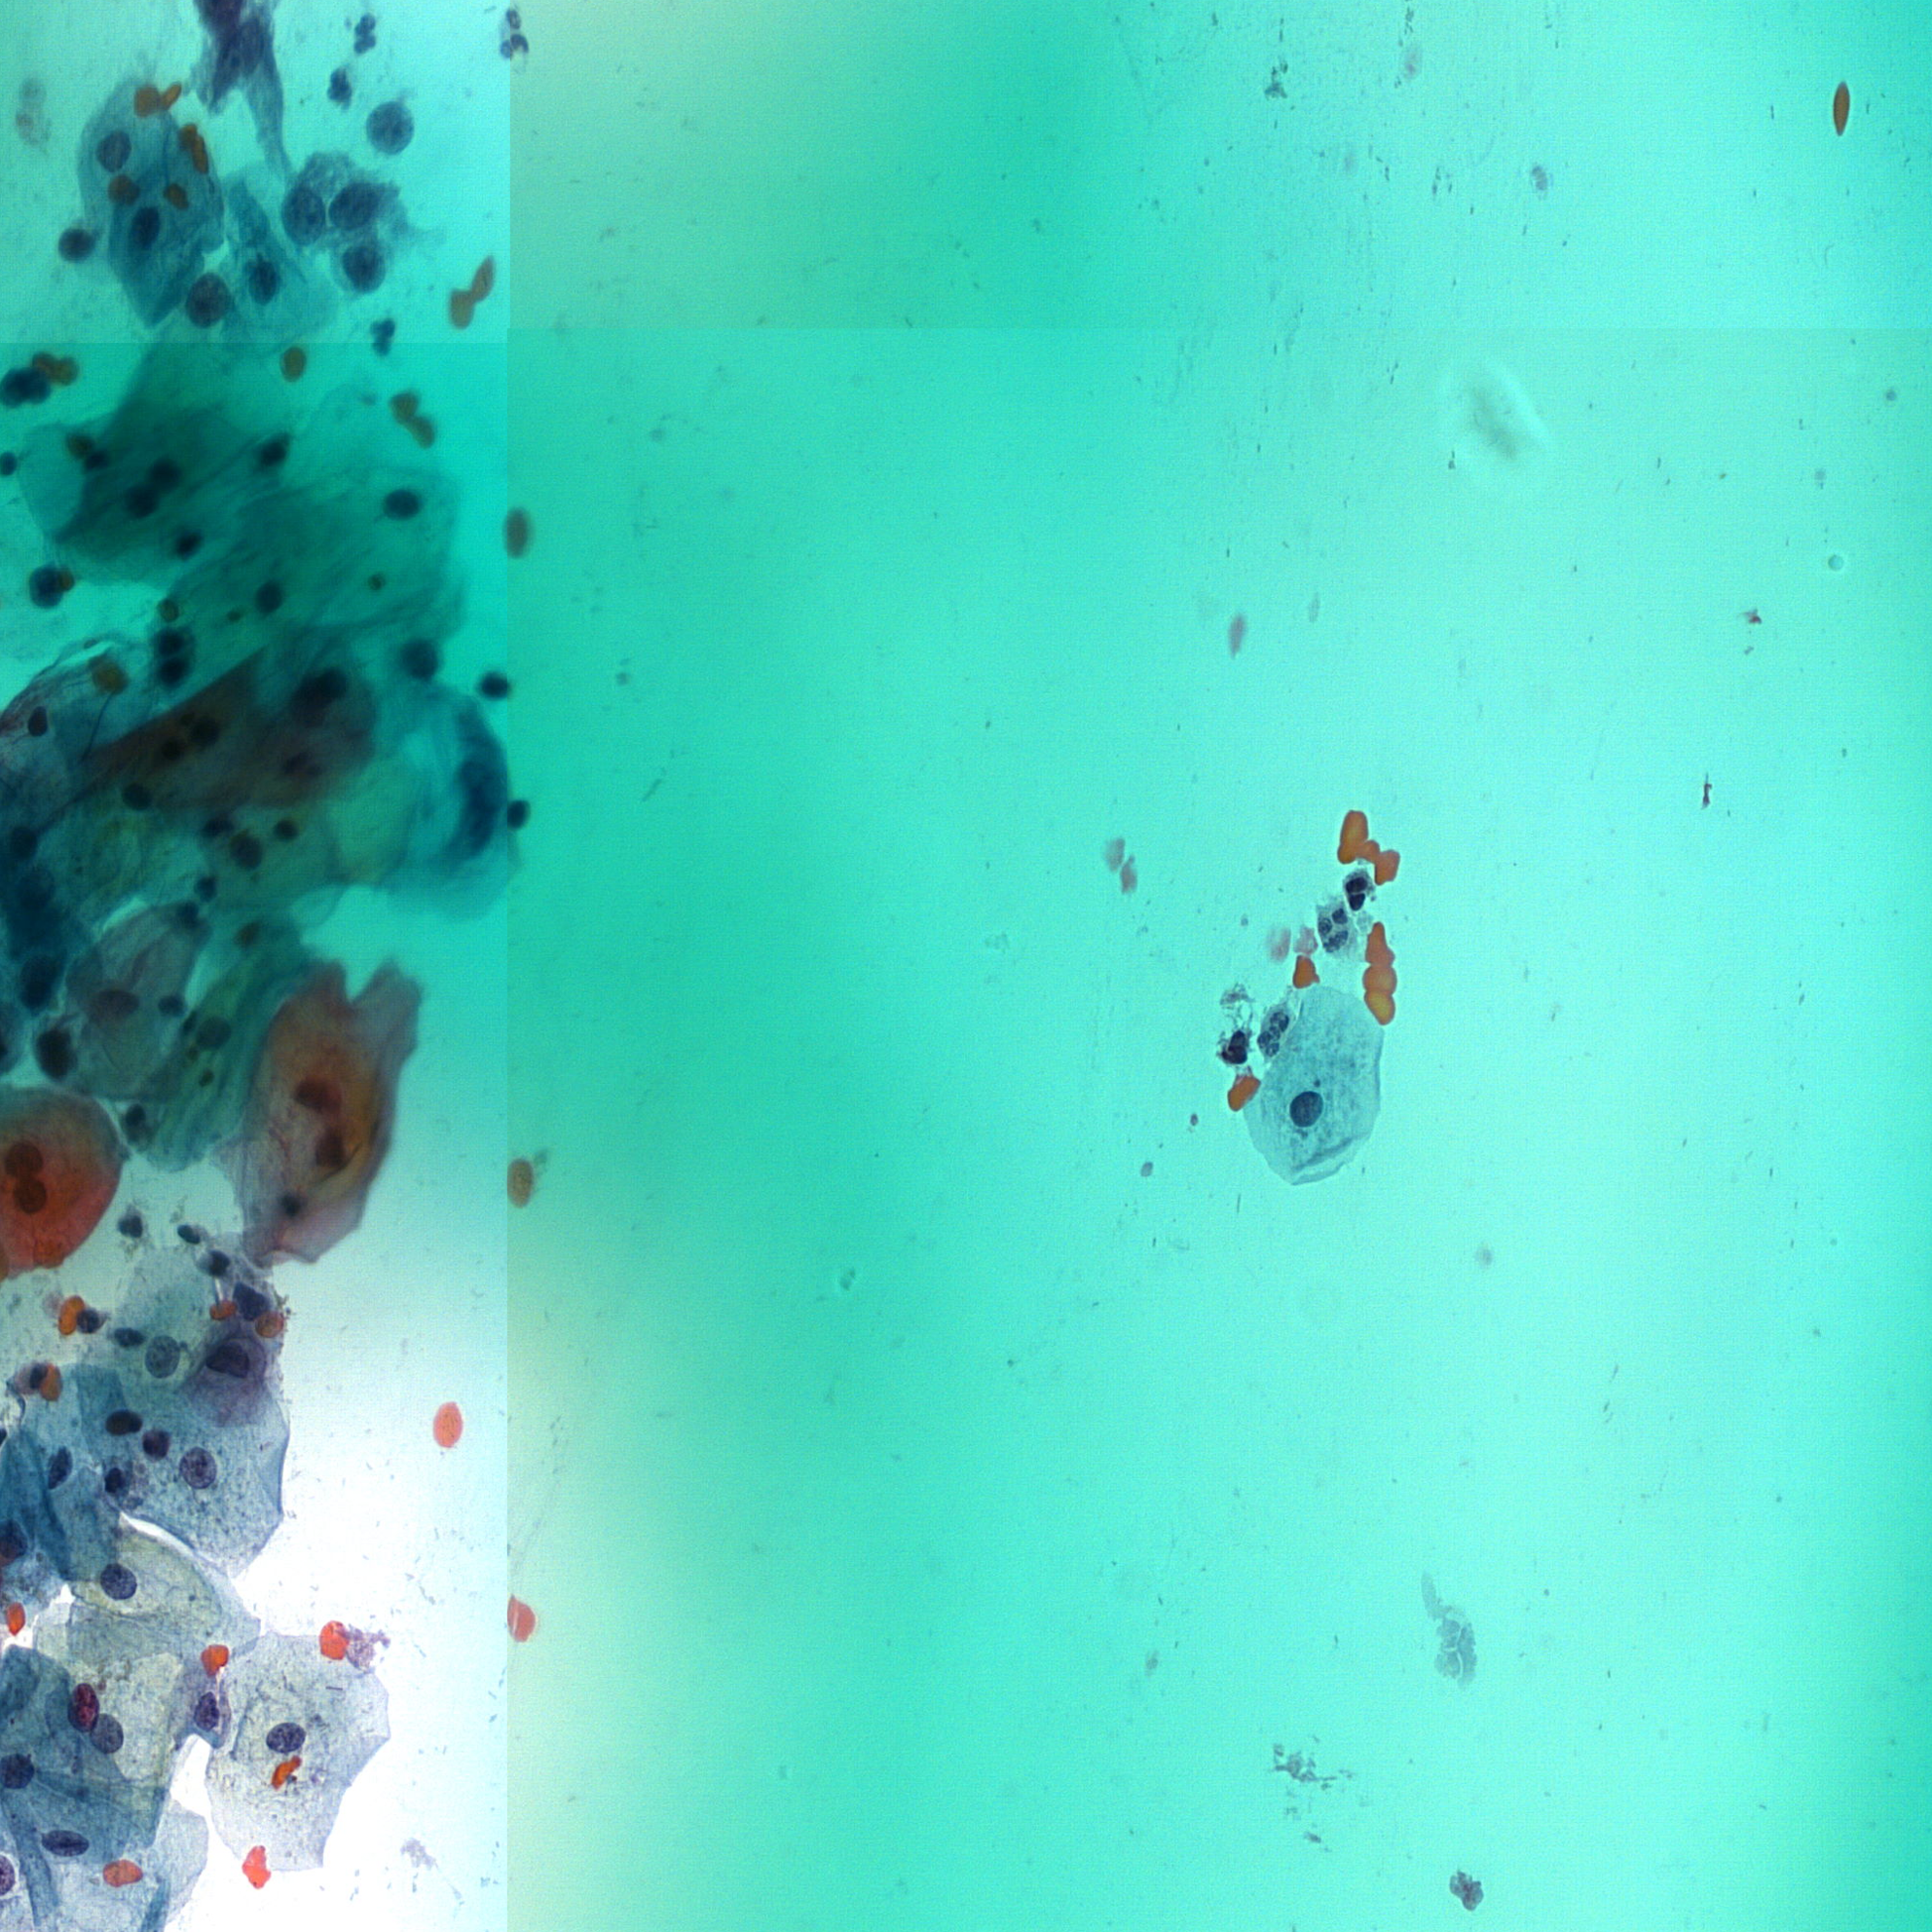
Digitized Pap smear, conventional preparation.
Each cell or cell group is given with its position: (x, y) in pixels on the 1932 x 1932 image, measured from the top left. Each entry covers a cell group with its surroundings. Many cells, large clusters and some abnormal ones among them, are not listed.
Abnormal cells (epithelial cell abnormality): (52, 1211)
Negative for intraepithelial lesion or malignancy (NILM): (66, 1000); (197, 1090); (185, 1616); (59, 1641); (281, 1701); (87, 1743)